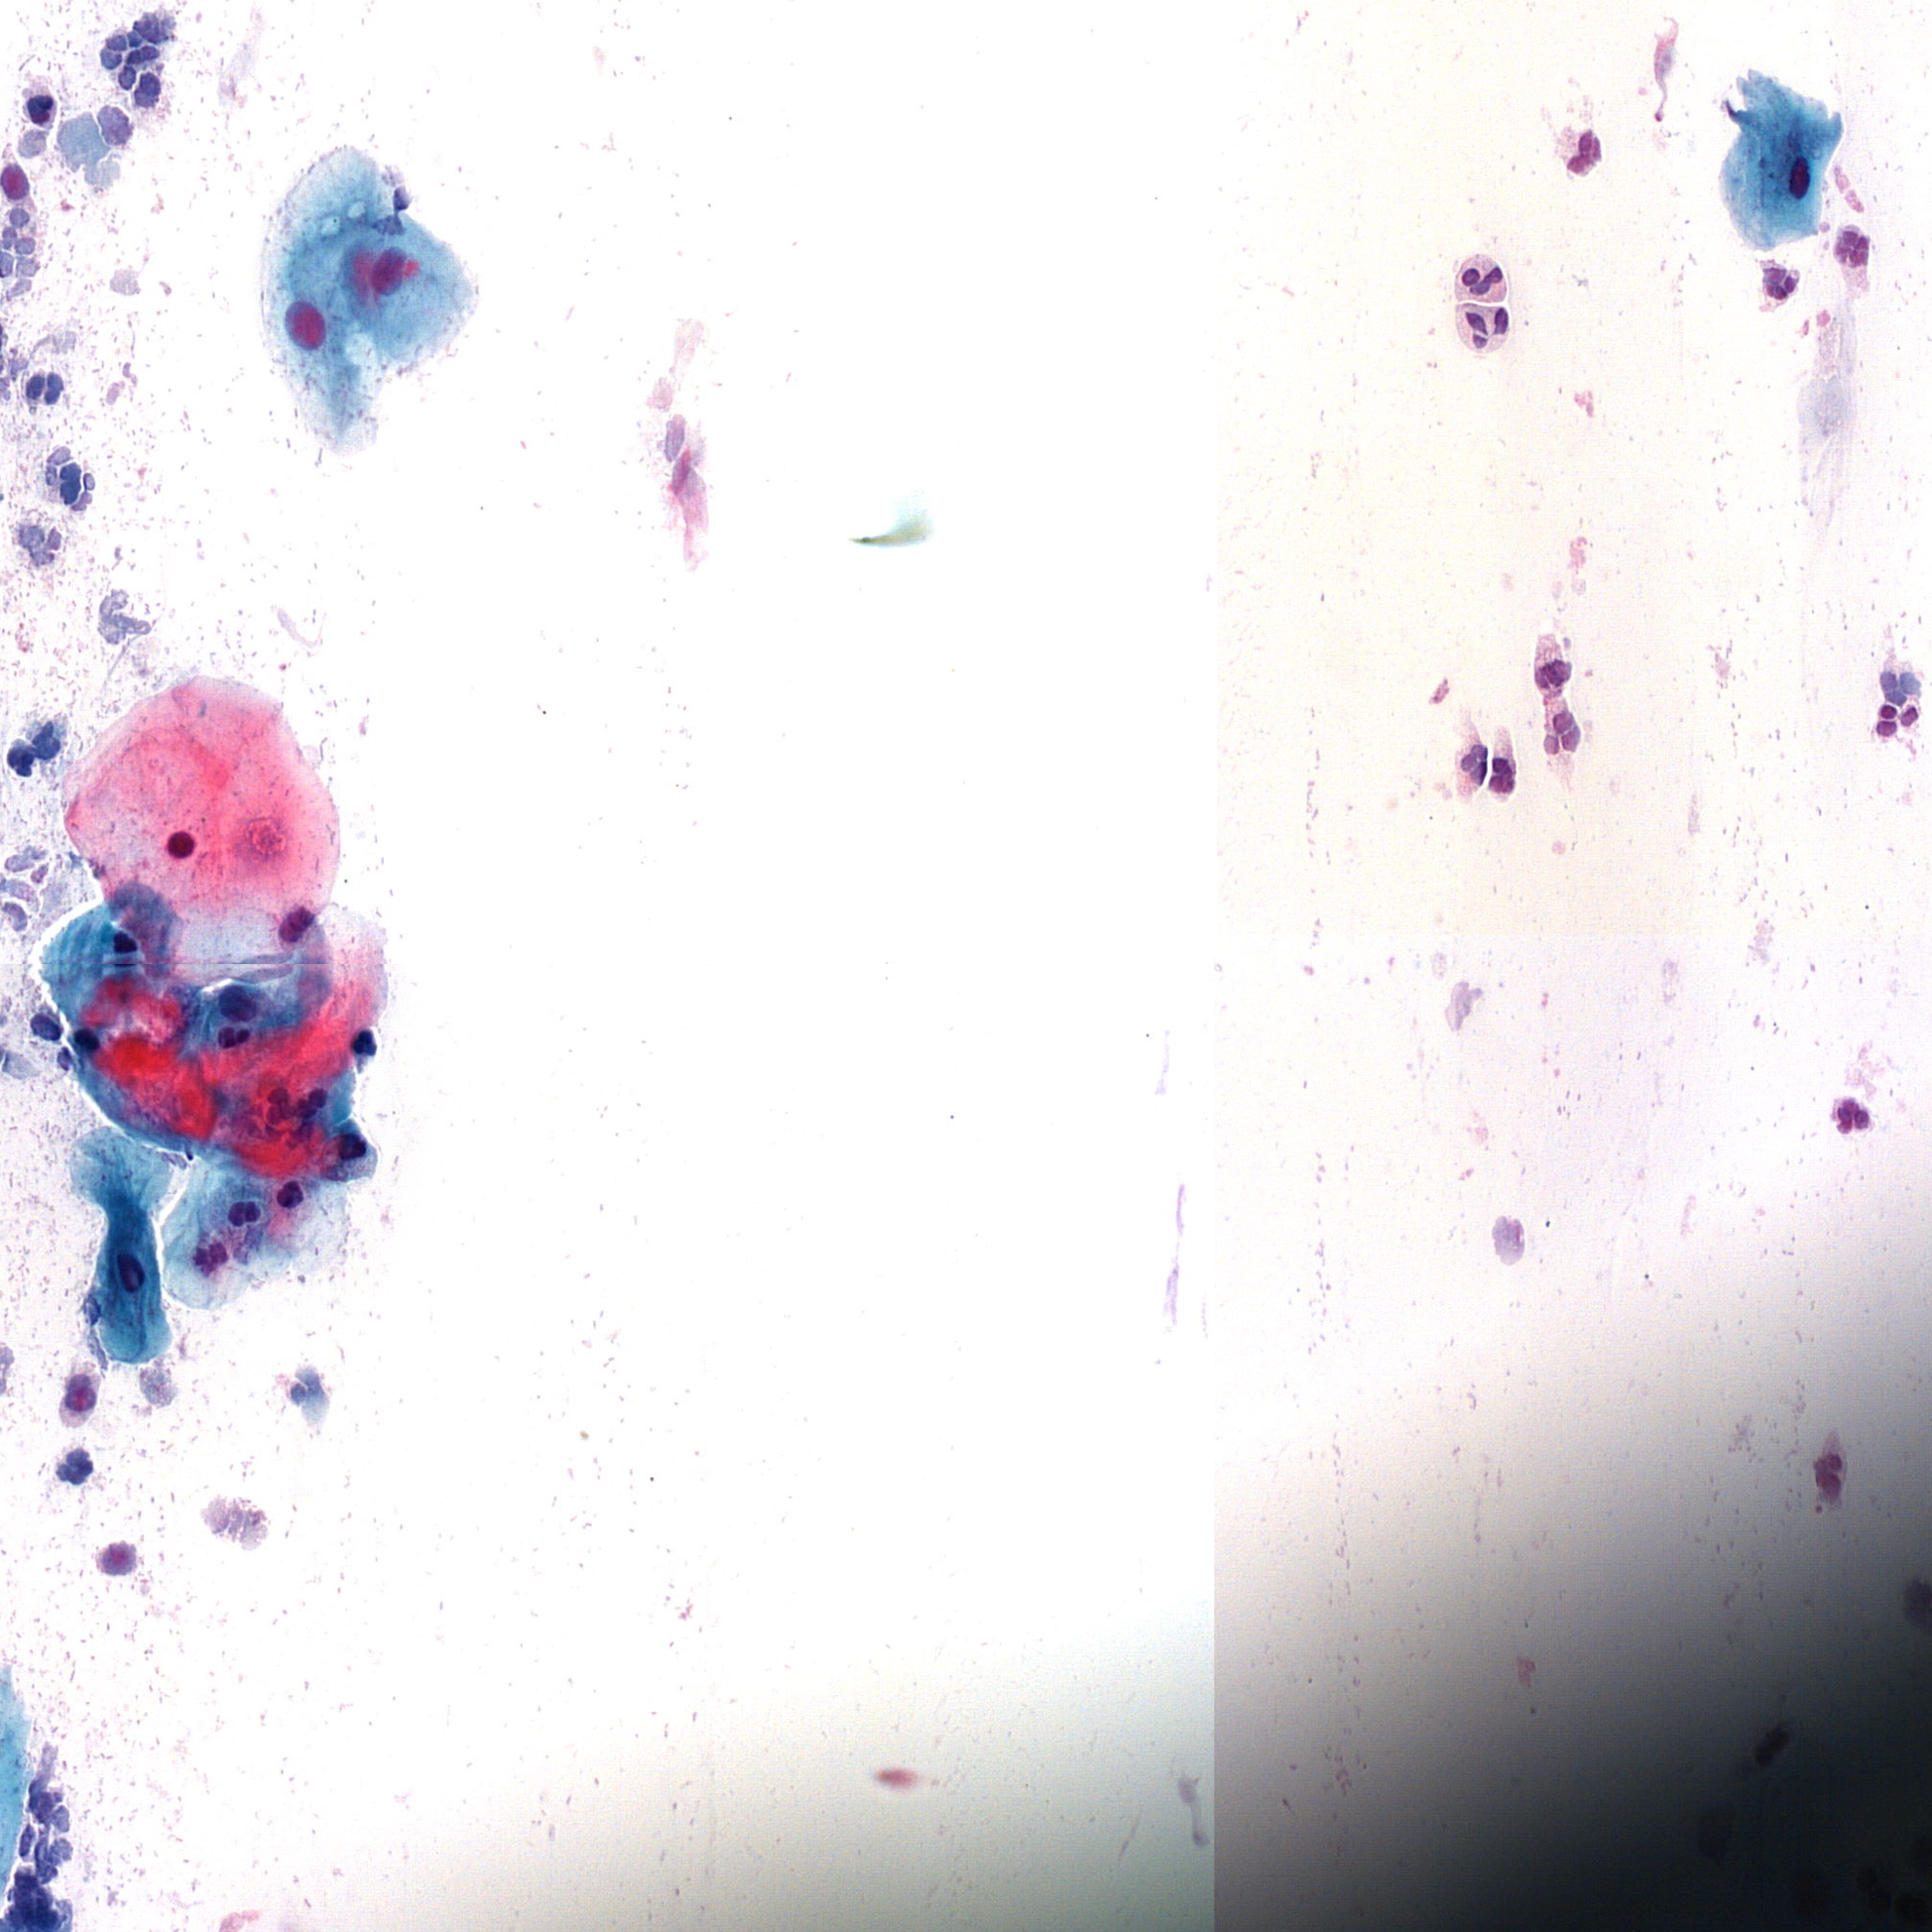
Cervical cytology (conventional smear), Papanicolaou stain.
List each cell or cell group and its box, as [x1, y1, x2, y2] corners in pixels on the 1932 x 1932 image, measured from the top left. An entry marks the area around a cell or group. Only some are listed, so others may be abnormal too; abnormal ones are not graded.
Normal cells (NILM) at [1637, 0, 1931, 327]